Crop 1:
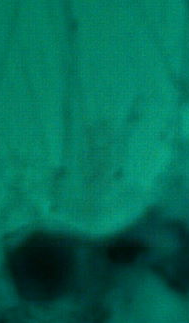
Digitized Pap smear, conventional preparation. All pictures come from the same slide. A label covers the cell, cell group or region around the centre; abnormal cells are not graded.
Interpretation: not interpretable.
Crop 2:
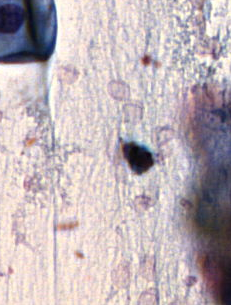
Interpretation: not interpretable.
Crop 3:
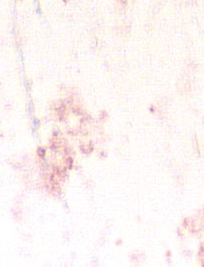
Interpretation: not interpretable.
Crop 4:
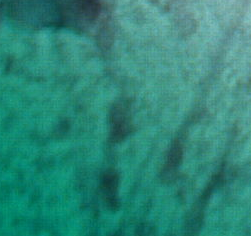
Classified as not interpretable.
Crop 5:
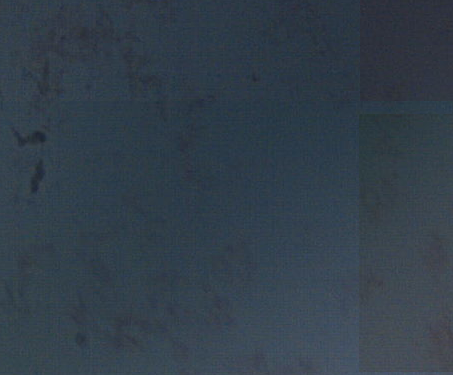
Not interpretable.
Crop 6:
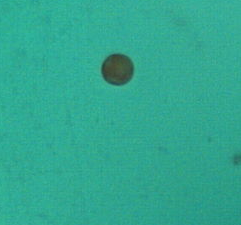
Read as not interpretable.
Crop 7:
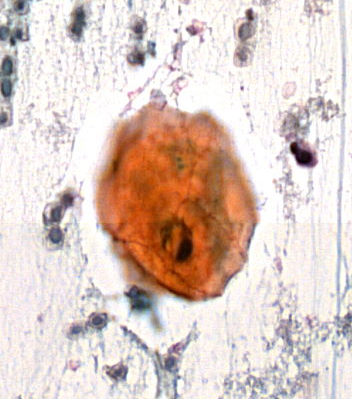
Seen here: not interpretable.
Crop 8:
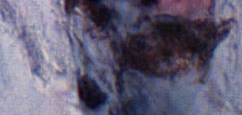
Not interpretable.